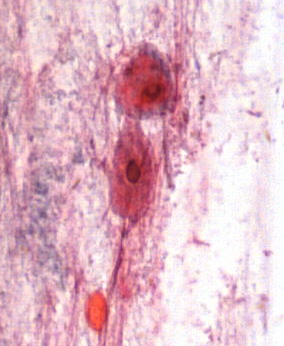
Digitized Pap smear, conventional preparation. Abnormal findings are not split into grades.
{"screening_result": "normal cells (NILM)"}